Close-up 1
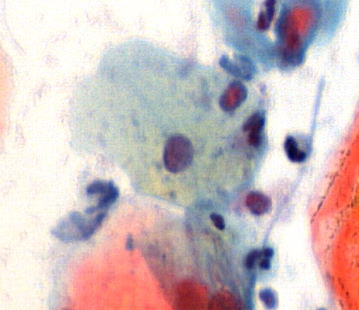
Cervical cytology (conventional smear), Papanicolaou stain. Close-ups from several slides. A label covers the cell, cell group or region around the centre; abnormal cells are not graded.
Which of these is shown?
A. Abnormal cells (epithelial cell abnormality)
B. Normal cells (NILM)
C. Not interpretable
B. Normal cells (NILM)
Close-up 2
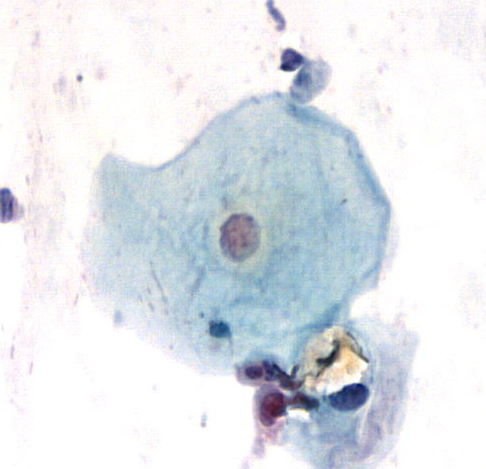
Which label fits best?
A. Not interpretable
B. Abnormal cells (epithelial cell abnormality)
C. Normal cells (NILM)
C. Normal cells (NILM)